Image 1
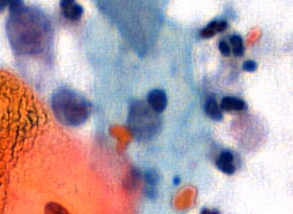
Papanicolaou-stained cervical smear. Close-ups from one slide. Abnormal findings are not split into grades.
Screening result: unsuitable for assessment
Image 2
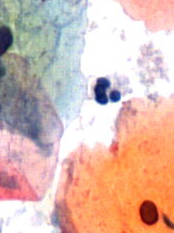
Screening result: negative for intraepithelial lesion or malignancy (NILM)
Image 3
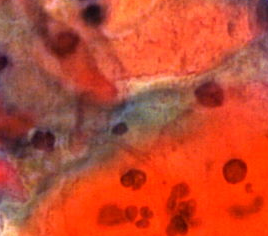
Screening result: negative for intraepithelial lesion or malignancy (NILM)
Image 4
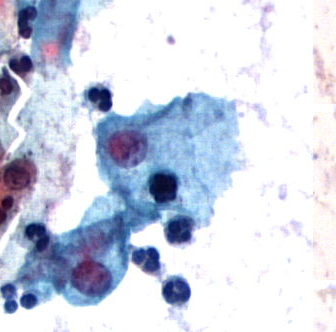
Screening result: epithelial cell abnormality